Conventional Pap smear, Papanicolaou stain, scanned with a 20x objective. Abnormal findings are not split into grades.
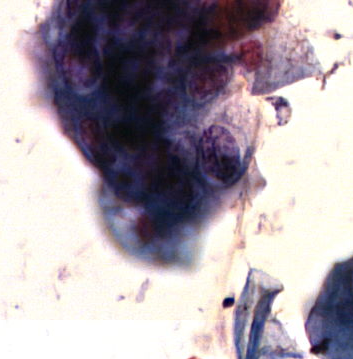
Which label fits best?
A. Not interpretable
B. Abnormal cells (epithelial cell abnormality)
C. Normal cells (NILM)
B. Abnormal cells (epithelial cell abnormality)